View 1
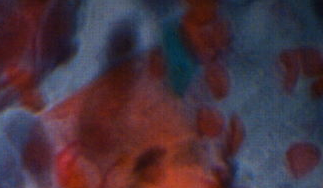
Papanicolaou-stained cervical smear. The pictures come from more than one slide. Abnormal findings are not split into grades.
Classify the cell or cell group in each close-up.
Interpretation: unsuitable for assessment.
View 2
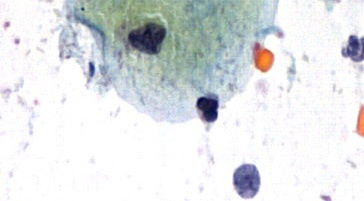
Normal, NILM.
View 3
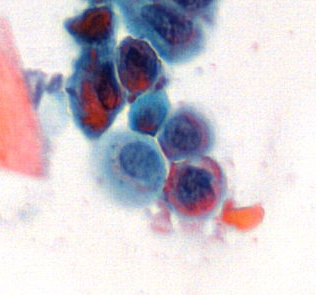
Interpretation: epithelial cell abnormality.
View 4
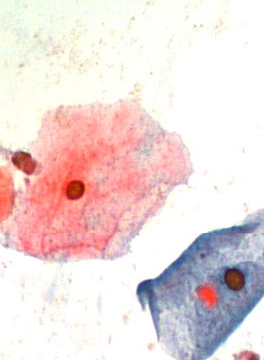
Interpretation: normal, NILM.
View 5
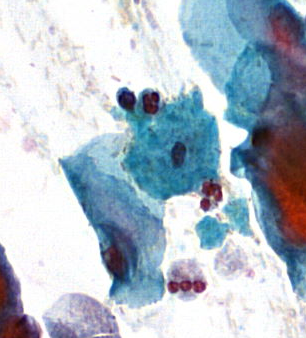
Classified as normal, NILM.
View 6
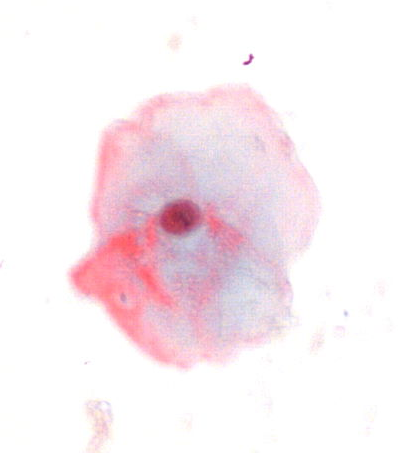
Interpretation: normal, NILM.